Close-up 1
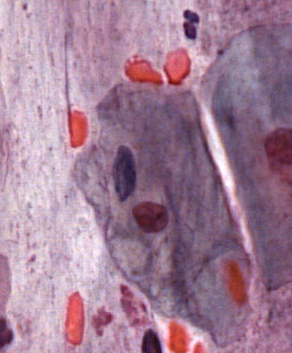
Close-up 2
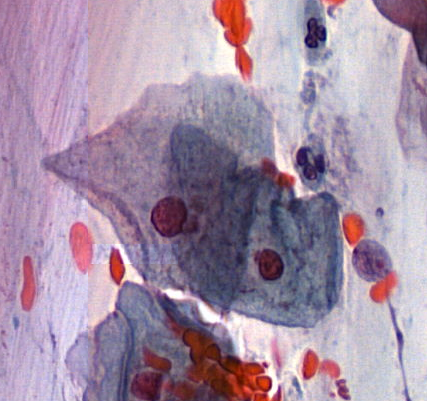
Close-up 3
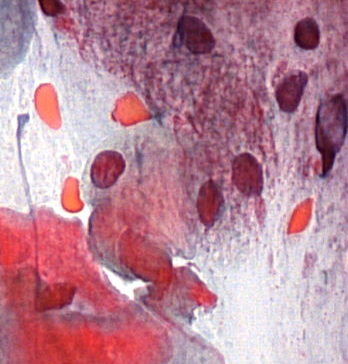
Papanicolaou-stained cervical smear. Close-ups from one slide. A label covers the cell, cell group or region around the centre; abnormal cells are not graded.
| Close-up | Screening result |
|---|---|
| 1 | normal, NILM |
| 2 | normal, NILM |
| 3 | normal, NILM |